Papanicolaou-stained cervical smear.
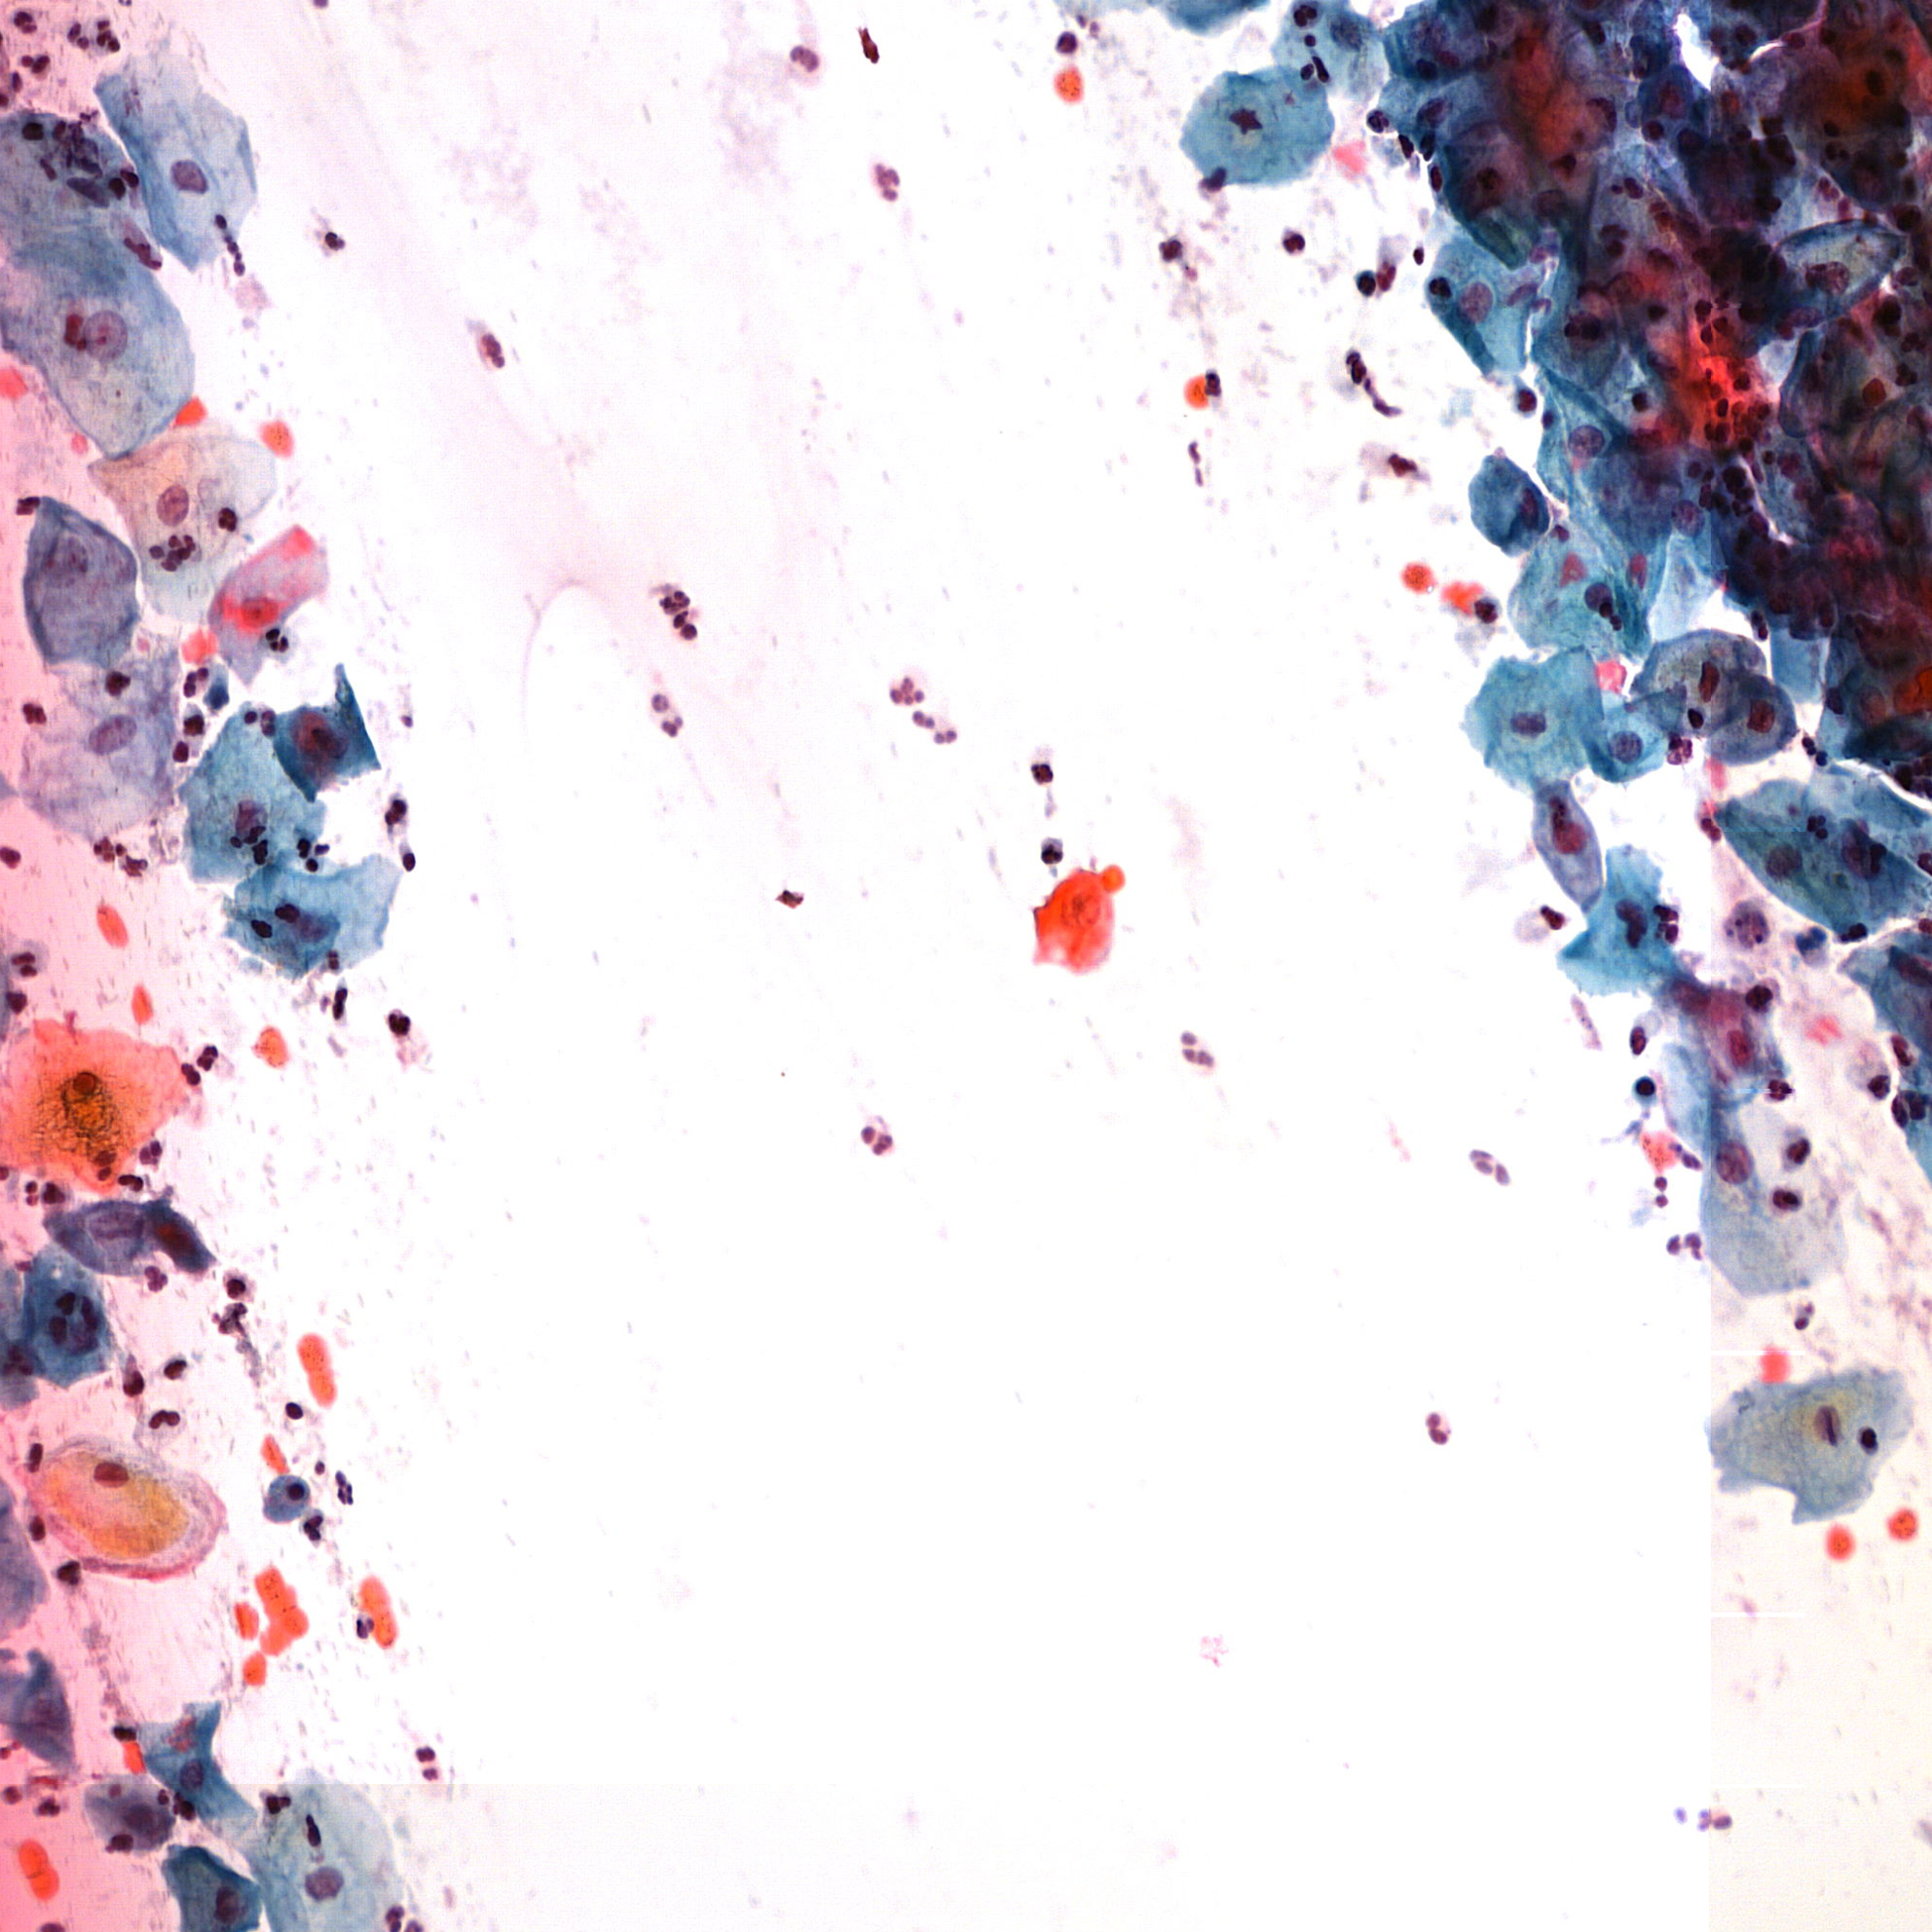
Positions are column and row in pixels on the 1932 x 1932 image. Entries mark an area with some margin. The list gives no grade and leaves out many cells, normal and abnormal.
Abnormal cells (epithelial cell abnormality): column 1791, row 851
Negative for intraepithelial lesion or malignancy (NILM): column 1260, row 112; column 173, row 274; column 62, row 589; column 1766, row 1203; column 1781, row 1440; column 303, row 1859